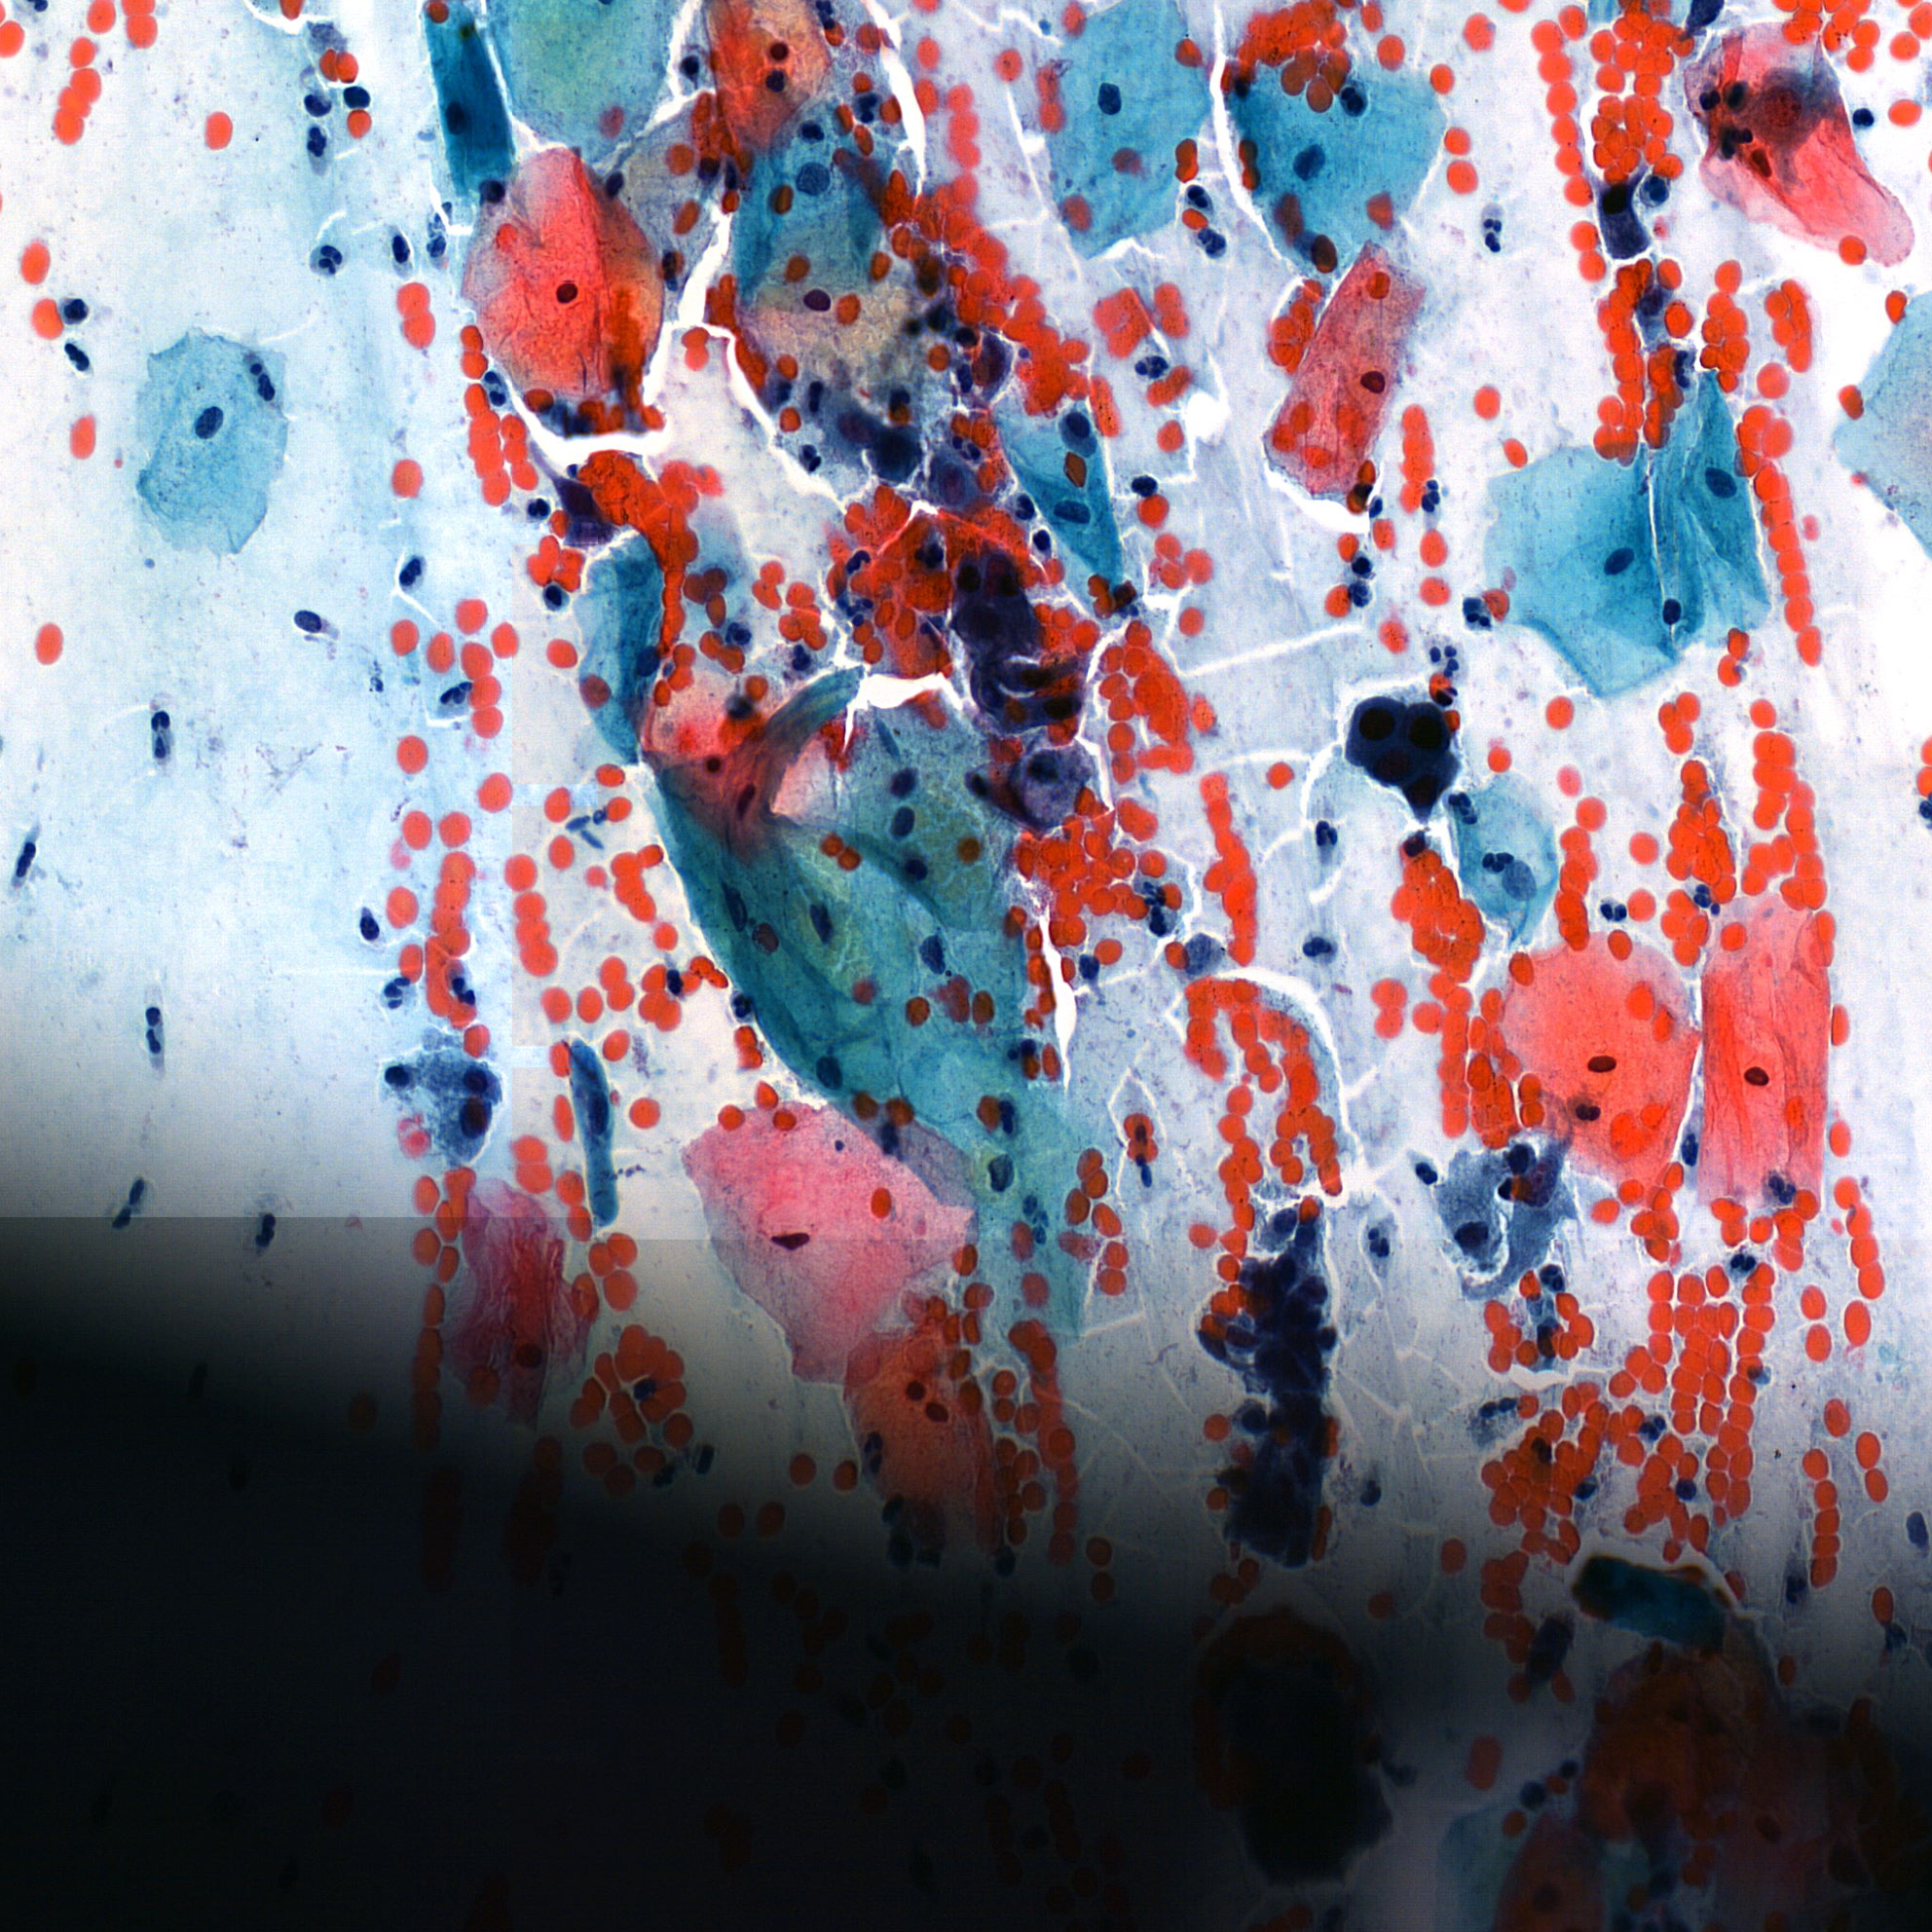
Digitized Pap smear, conventional preparation.
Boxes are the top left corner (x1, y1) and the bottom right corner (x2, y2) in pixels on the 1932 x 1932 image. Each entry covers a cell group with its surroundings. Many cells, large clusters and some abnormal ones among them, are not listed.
No epithelial abnormality (NILM) at x1=1164, y1=0, x2=1528, y2=323
No epithelial abnormality (NILM) at x1=1187, y1=180, x2=1534, y2=591
Unsuitable for assessment at x1=1751, y1=213, x2=1932, y2=632
No epithelial abnormality (NILM) at x1=31, y1=238, x2=405, y2=636